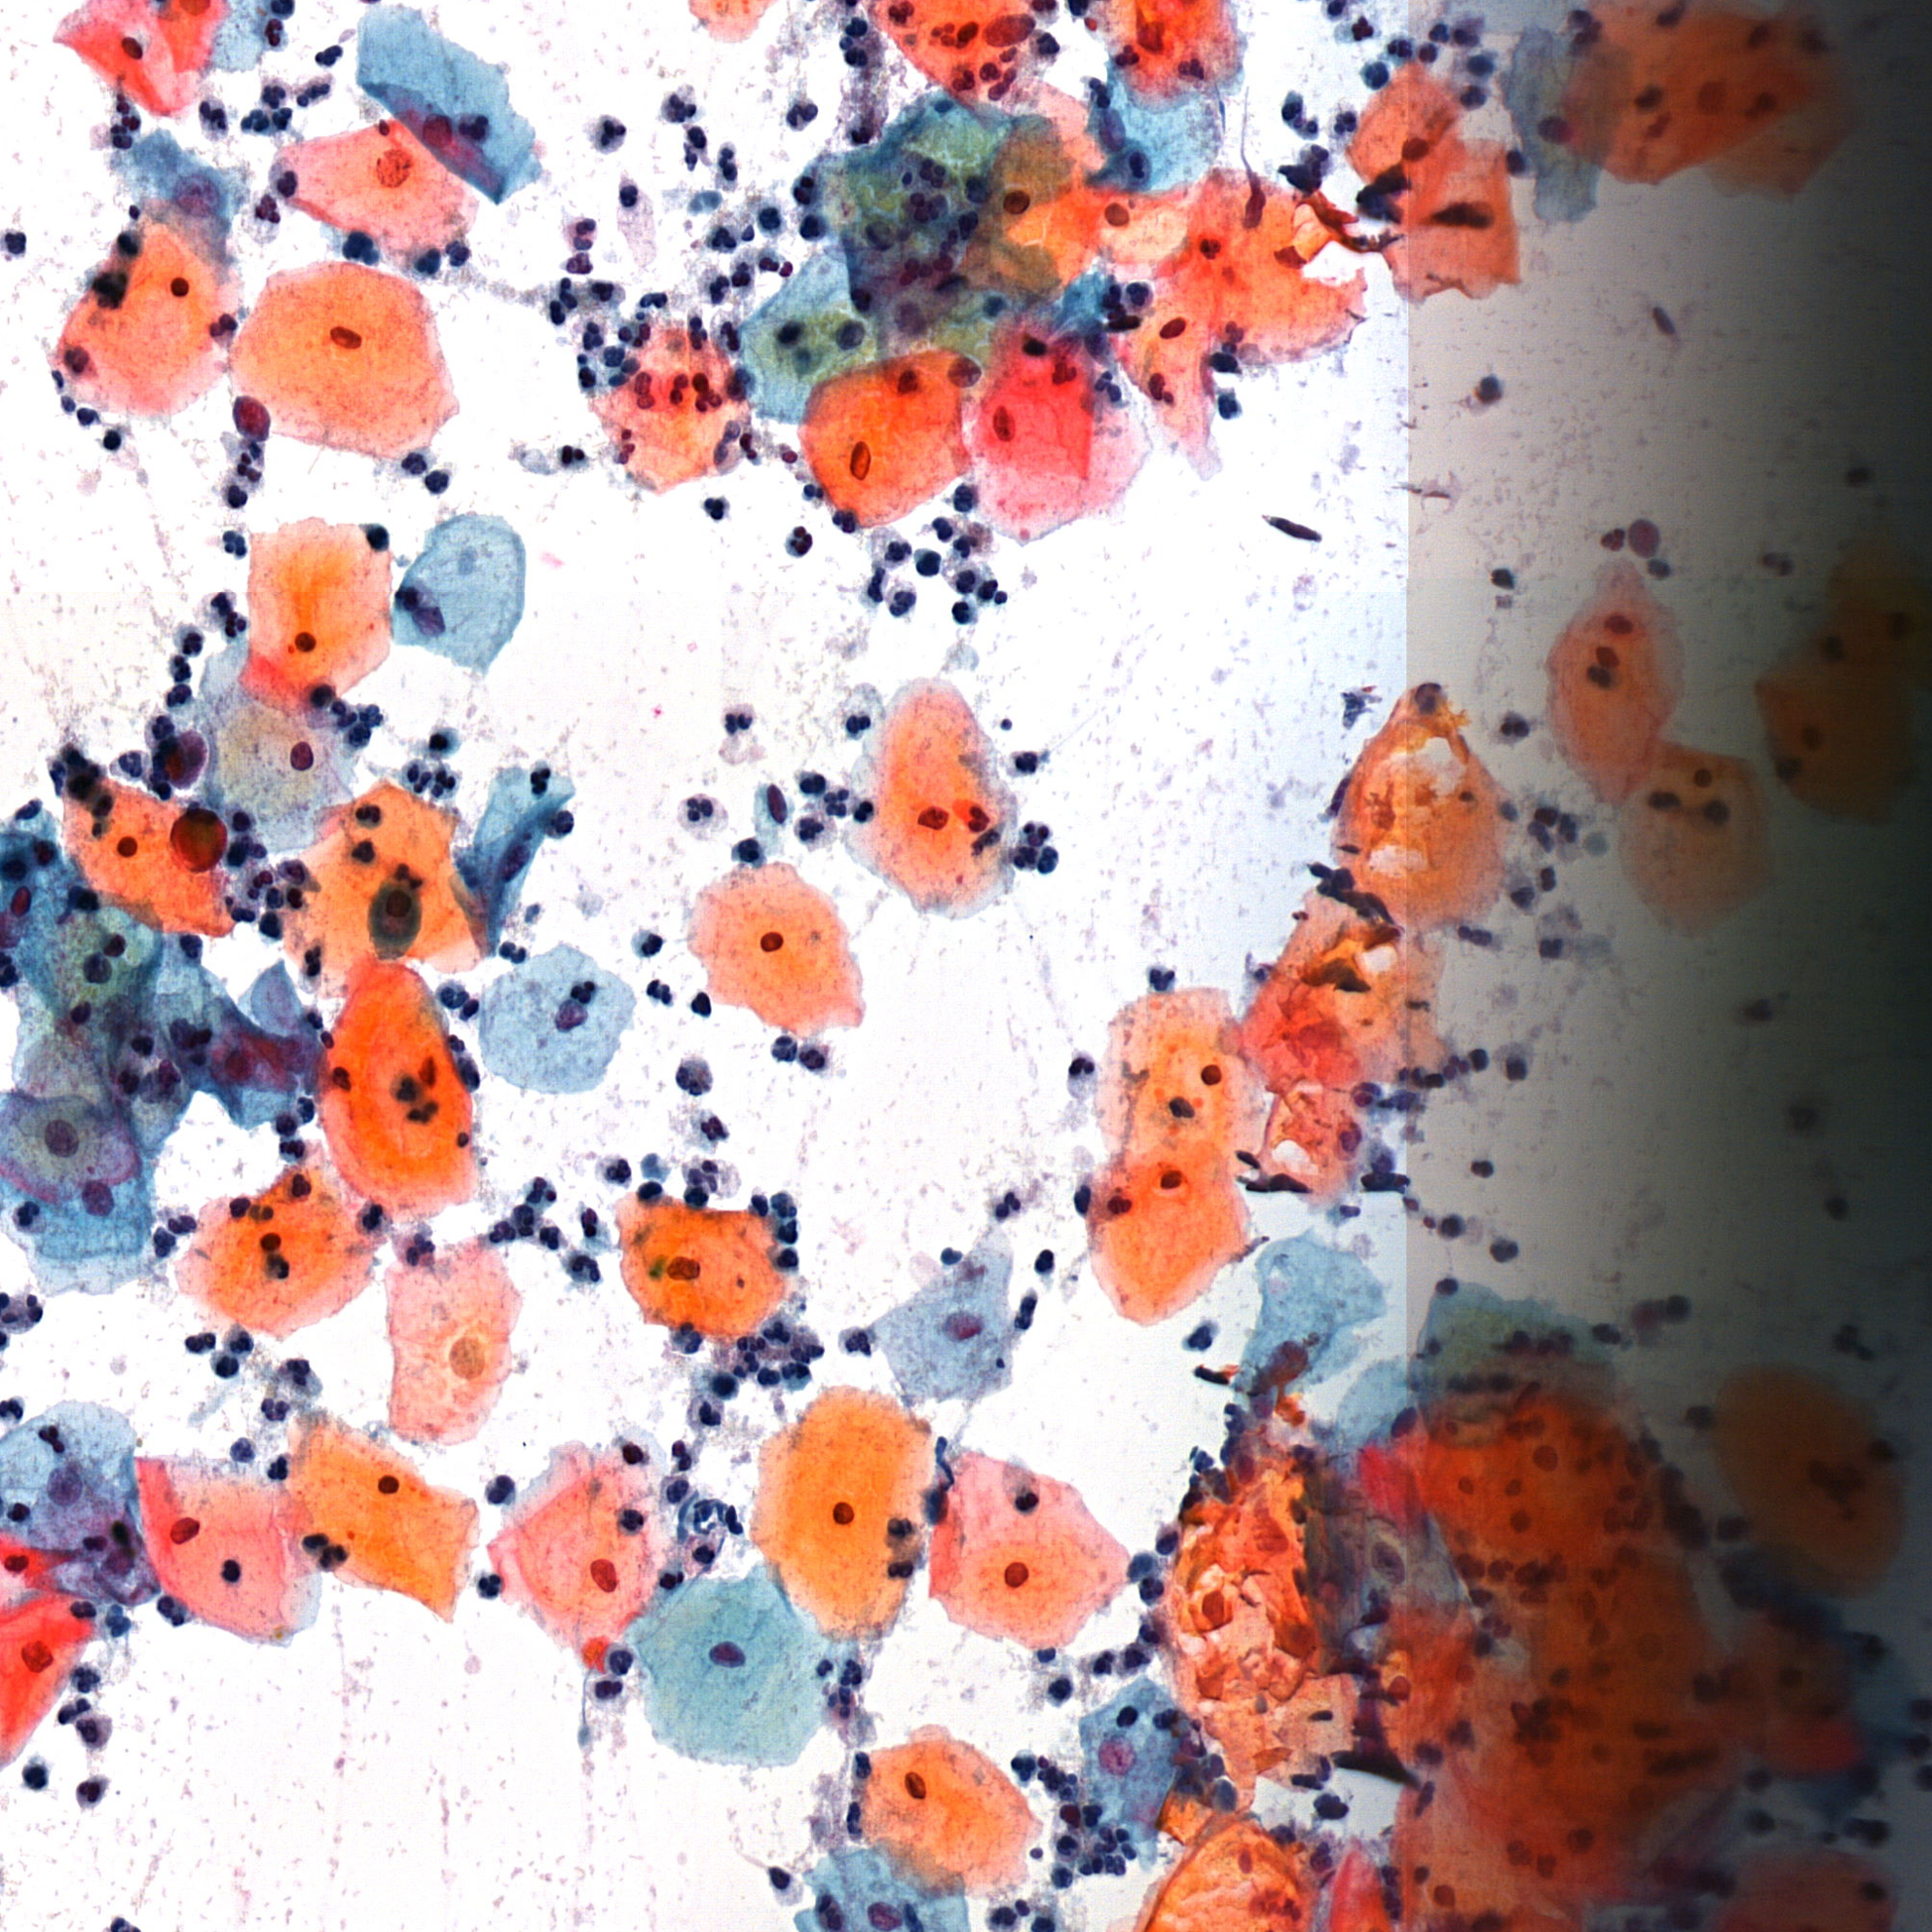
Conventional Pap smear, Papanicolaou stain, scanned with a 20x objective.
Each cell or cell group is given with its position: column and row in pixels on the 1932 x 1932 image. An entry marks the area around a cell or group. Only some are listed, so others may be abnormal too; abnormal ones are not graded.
1. Normal cells (NILM): column 448, row 128
2. Normal cells (NILM): column 455, row 589
3. Normal cells (NILM): column 279, row 757
4. Normal cells (NILM): column 552, row 1021
5. Normal cells (NILM): column 949, row 1322
6. Normal cells (NILM): column 1309, row 1325
7. Normal cells (NILM): column 741, row 1665
8. Normal cells (NILM): column 889, row 1893